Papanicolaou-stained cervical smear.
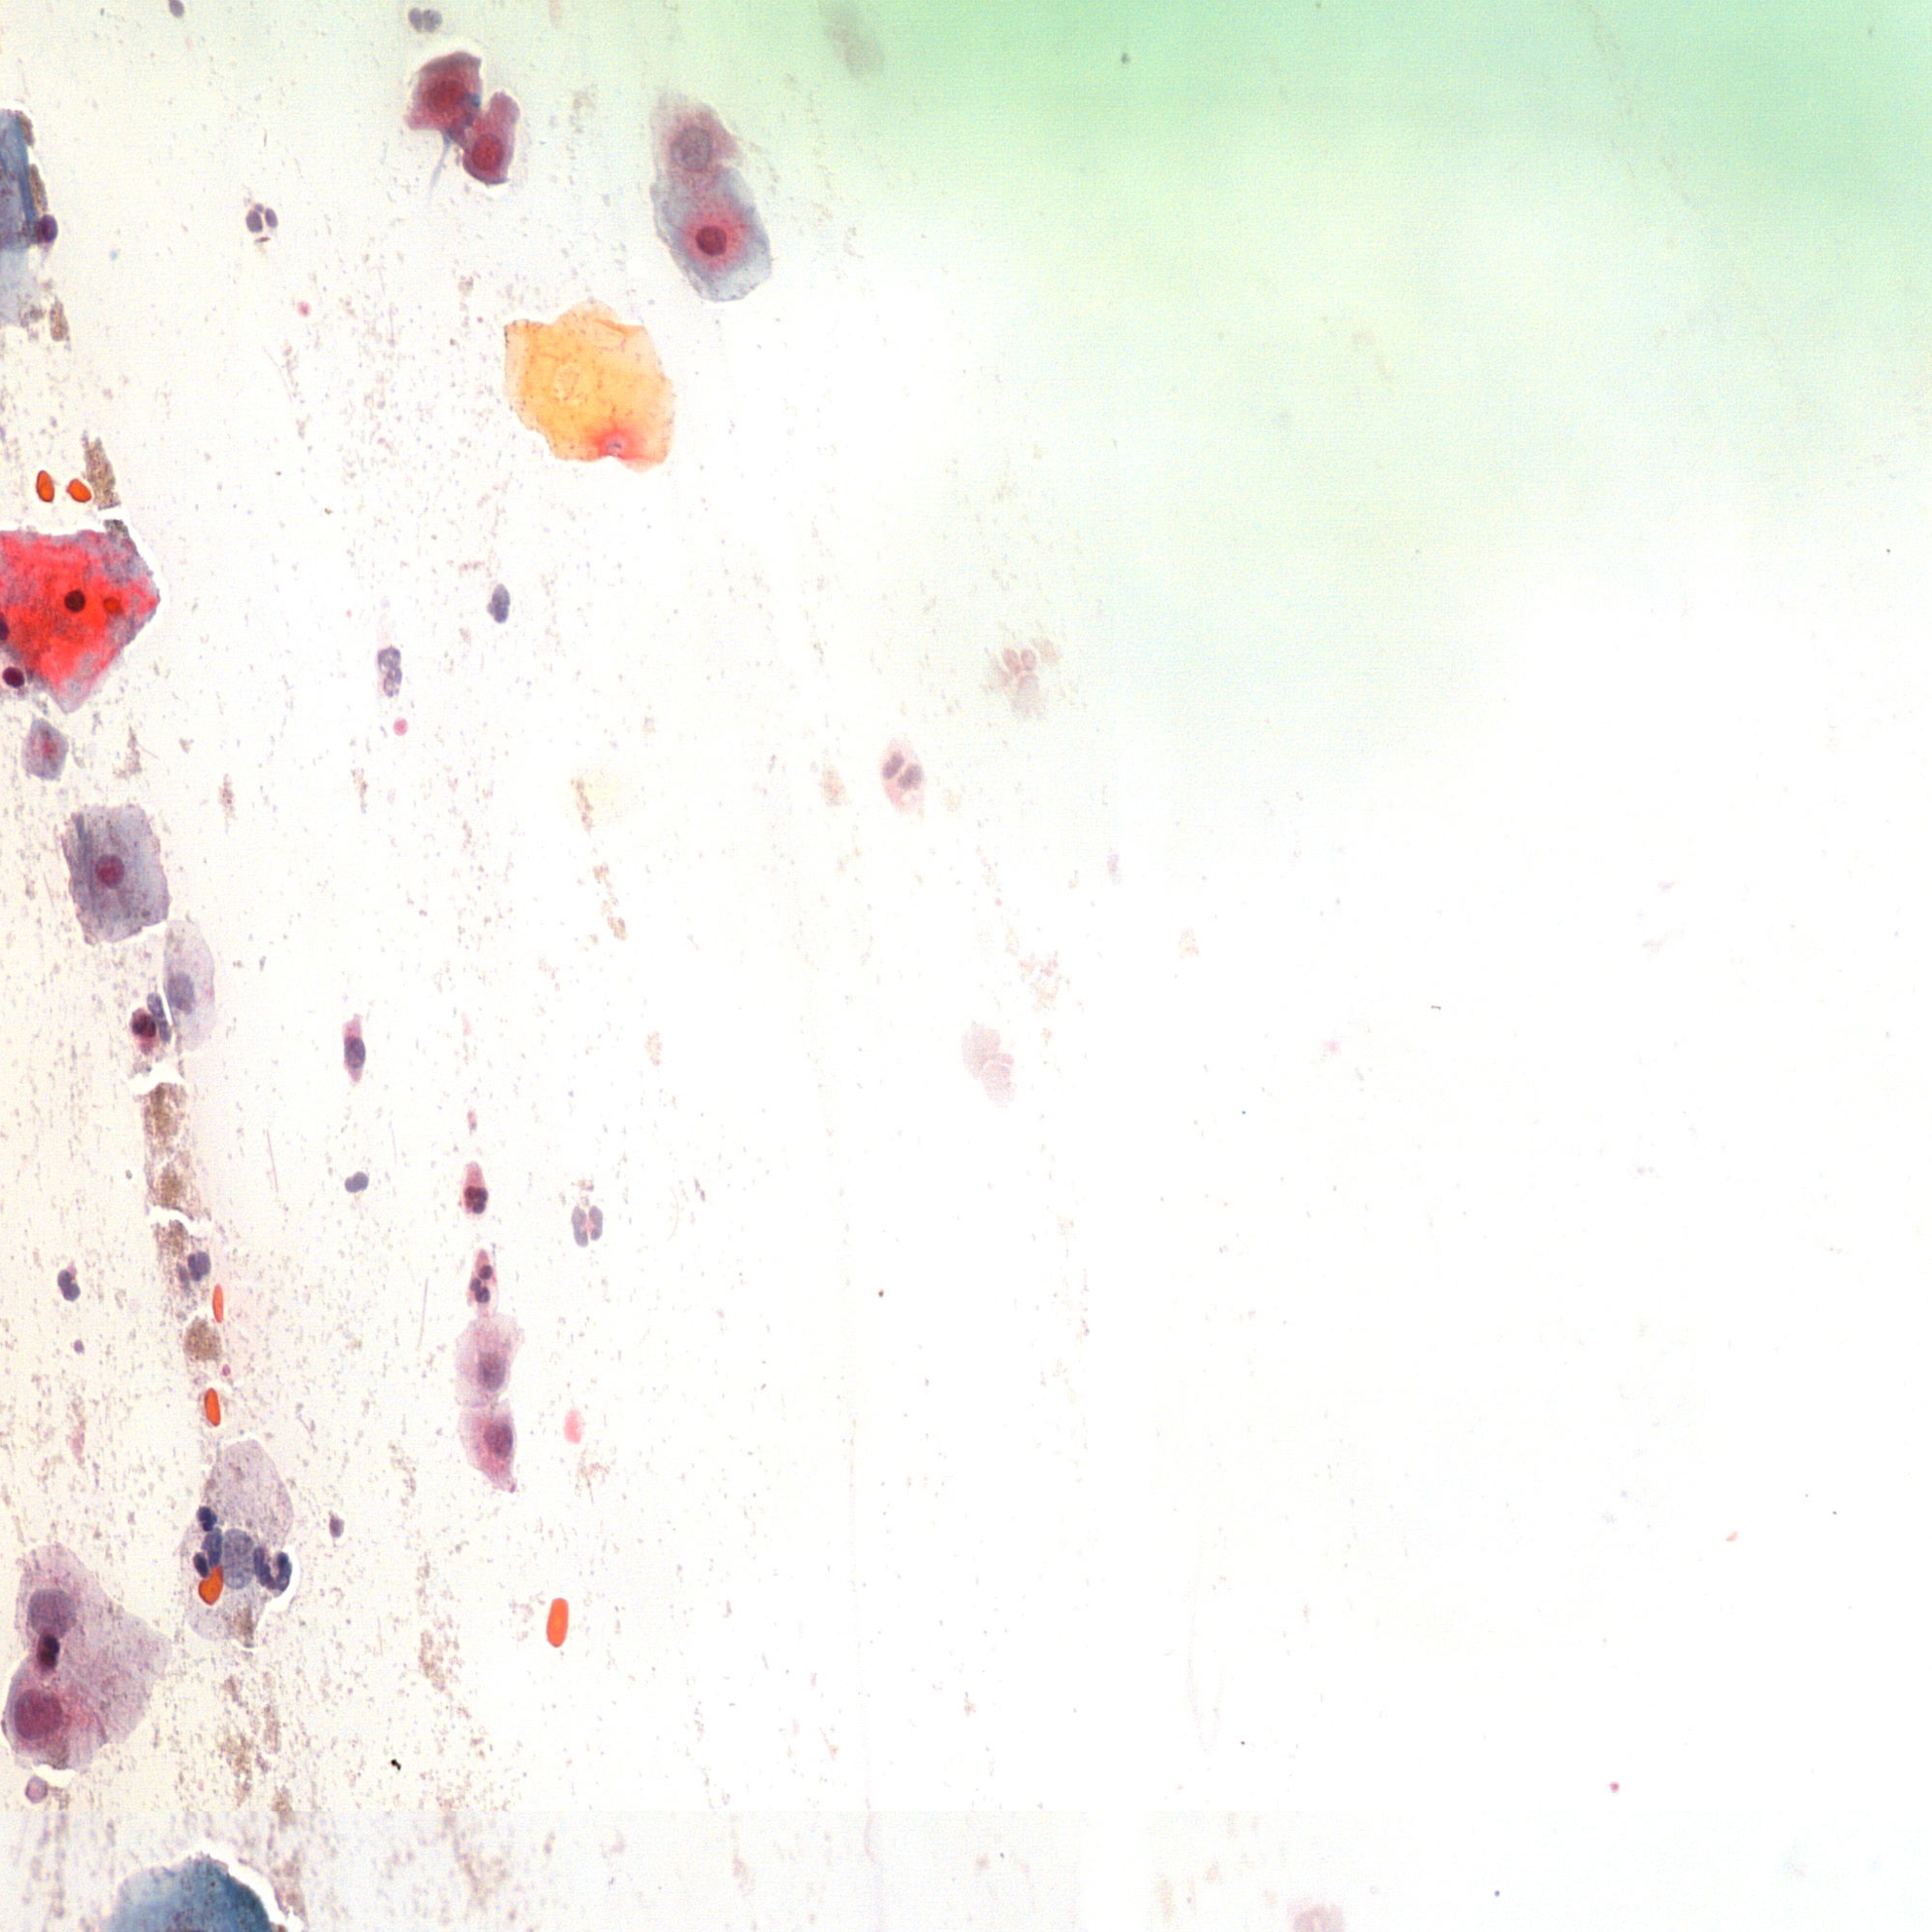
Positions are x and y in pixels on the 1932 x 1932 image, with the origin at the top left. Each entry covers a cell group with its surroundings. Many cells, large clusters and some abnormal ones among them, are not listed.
- x=63, y=619: normal, NILM
- x=56, y=1591: abnormal cells (epithelial cell abnormality)